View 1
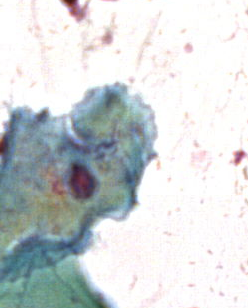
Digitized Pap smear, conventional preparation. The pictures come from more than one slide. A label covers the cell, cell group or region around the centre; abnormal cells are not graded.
Read as negative for intraepithelial lesion or malignancy (NILM).
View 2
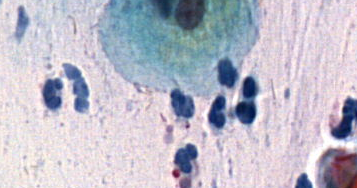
Not suitable for evaluation.
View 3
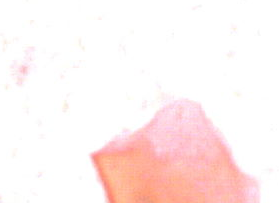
Read as not suitable for evaluation.
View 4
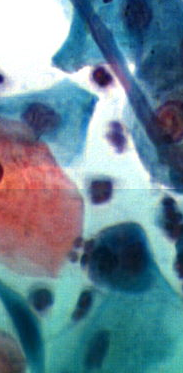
Negative for intraepithelial lesion or malignancy (NILM).
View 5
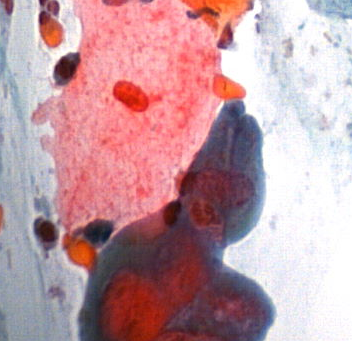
Classified as abnormal epithelial cells.
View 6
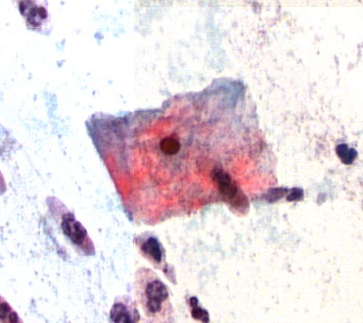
Classified as negative for intraepithelial lesion or malignancy (NILM).
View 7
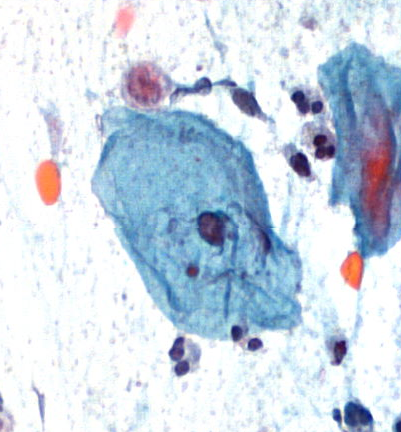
Negative for intraepithelial lesion or malignancy (NILM).
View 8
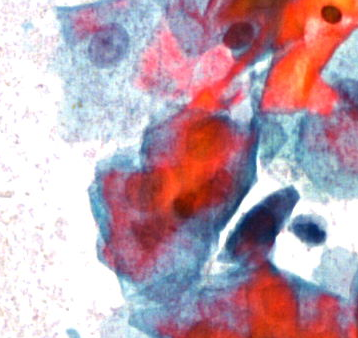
Abnormal epithelial cells.